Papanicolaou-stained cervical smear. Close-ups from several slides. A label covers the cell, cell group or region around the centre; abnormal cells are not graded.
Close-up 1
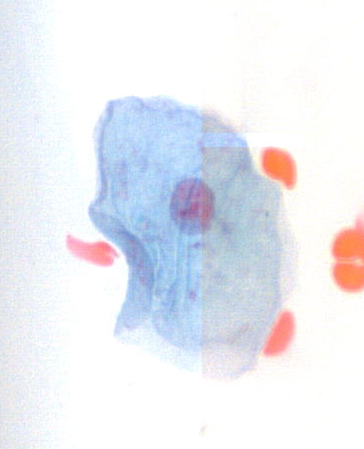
Screening result: no epithelial abnormality (NILM)
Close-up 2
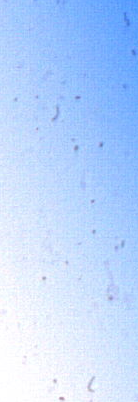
Screening result: unsuitable for assessment
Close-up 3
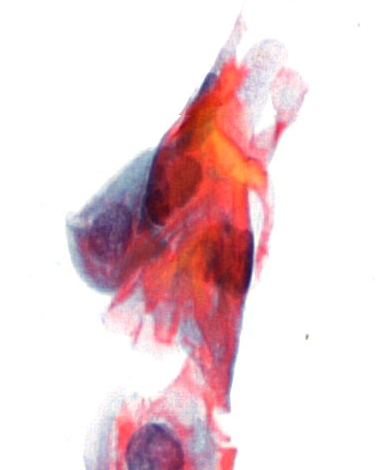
Screening result: abnormal epithelial cells
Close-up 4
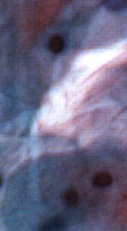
Screening result: no epithelial abnormality (NILM)